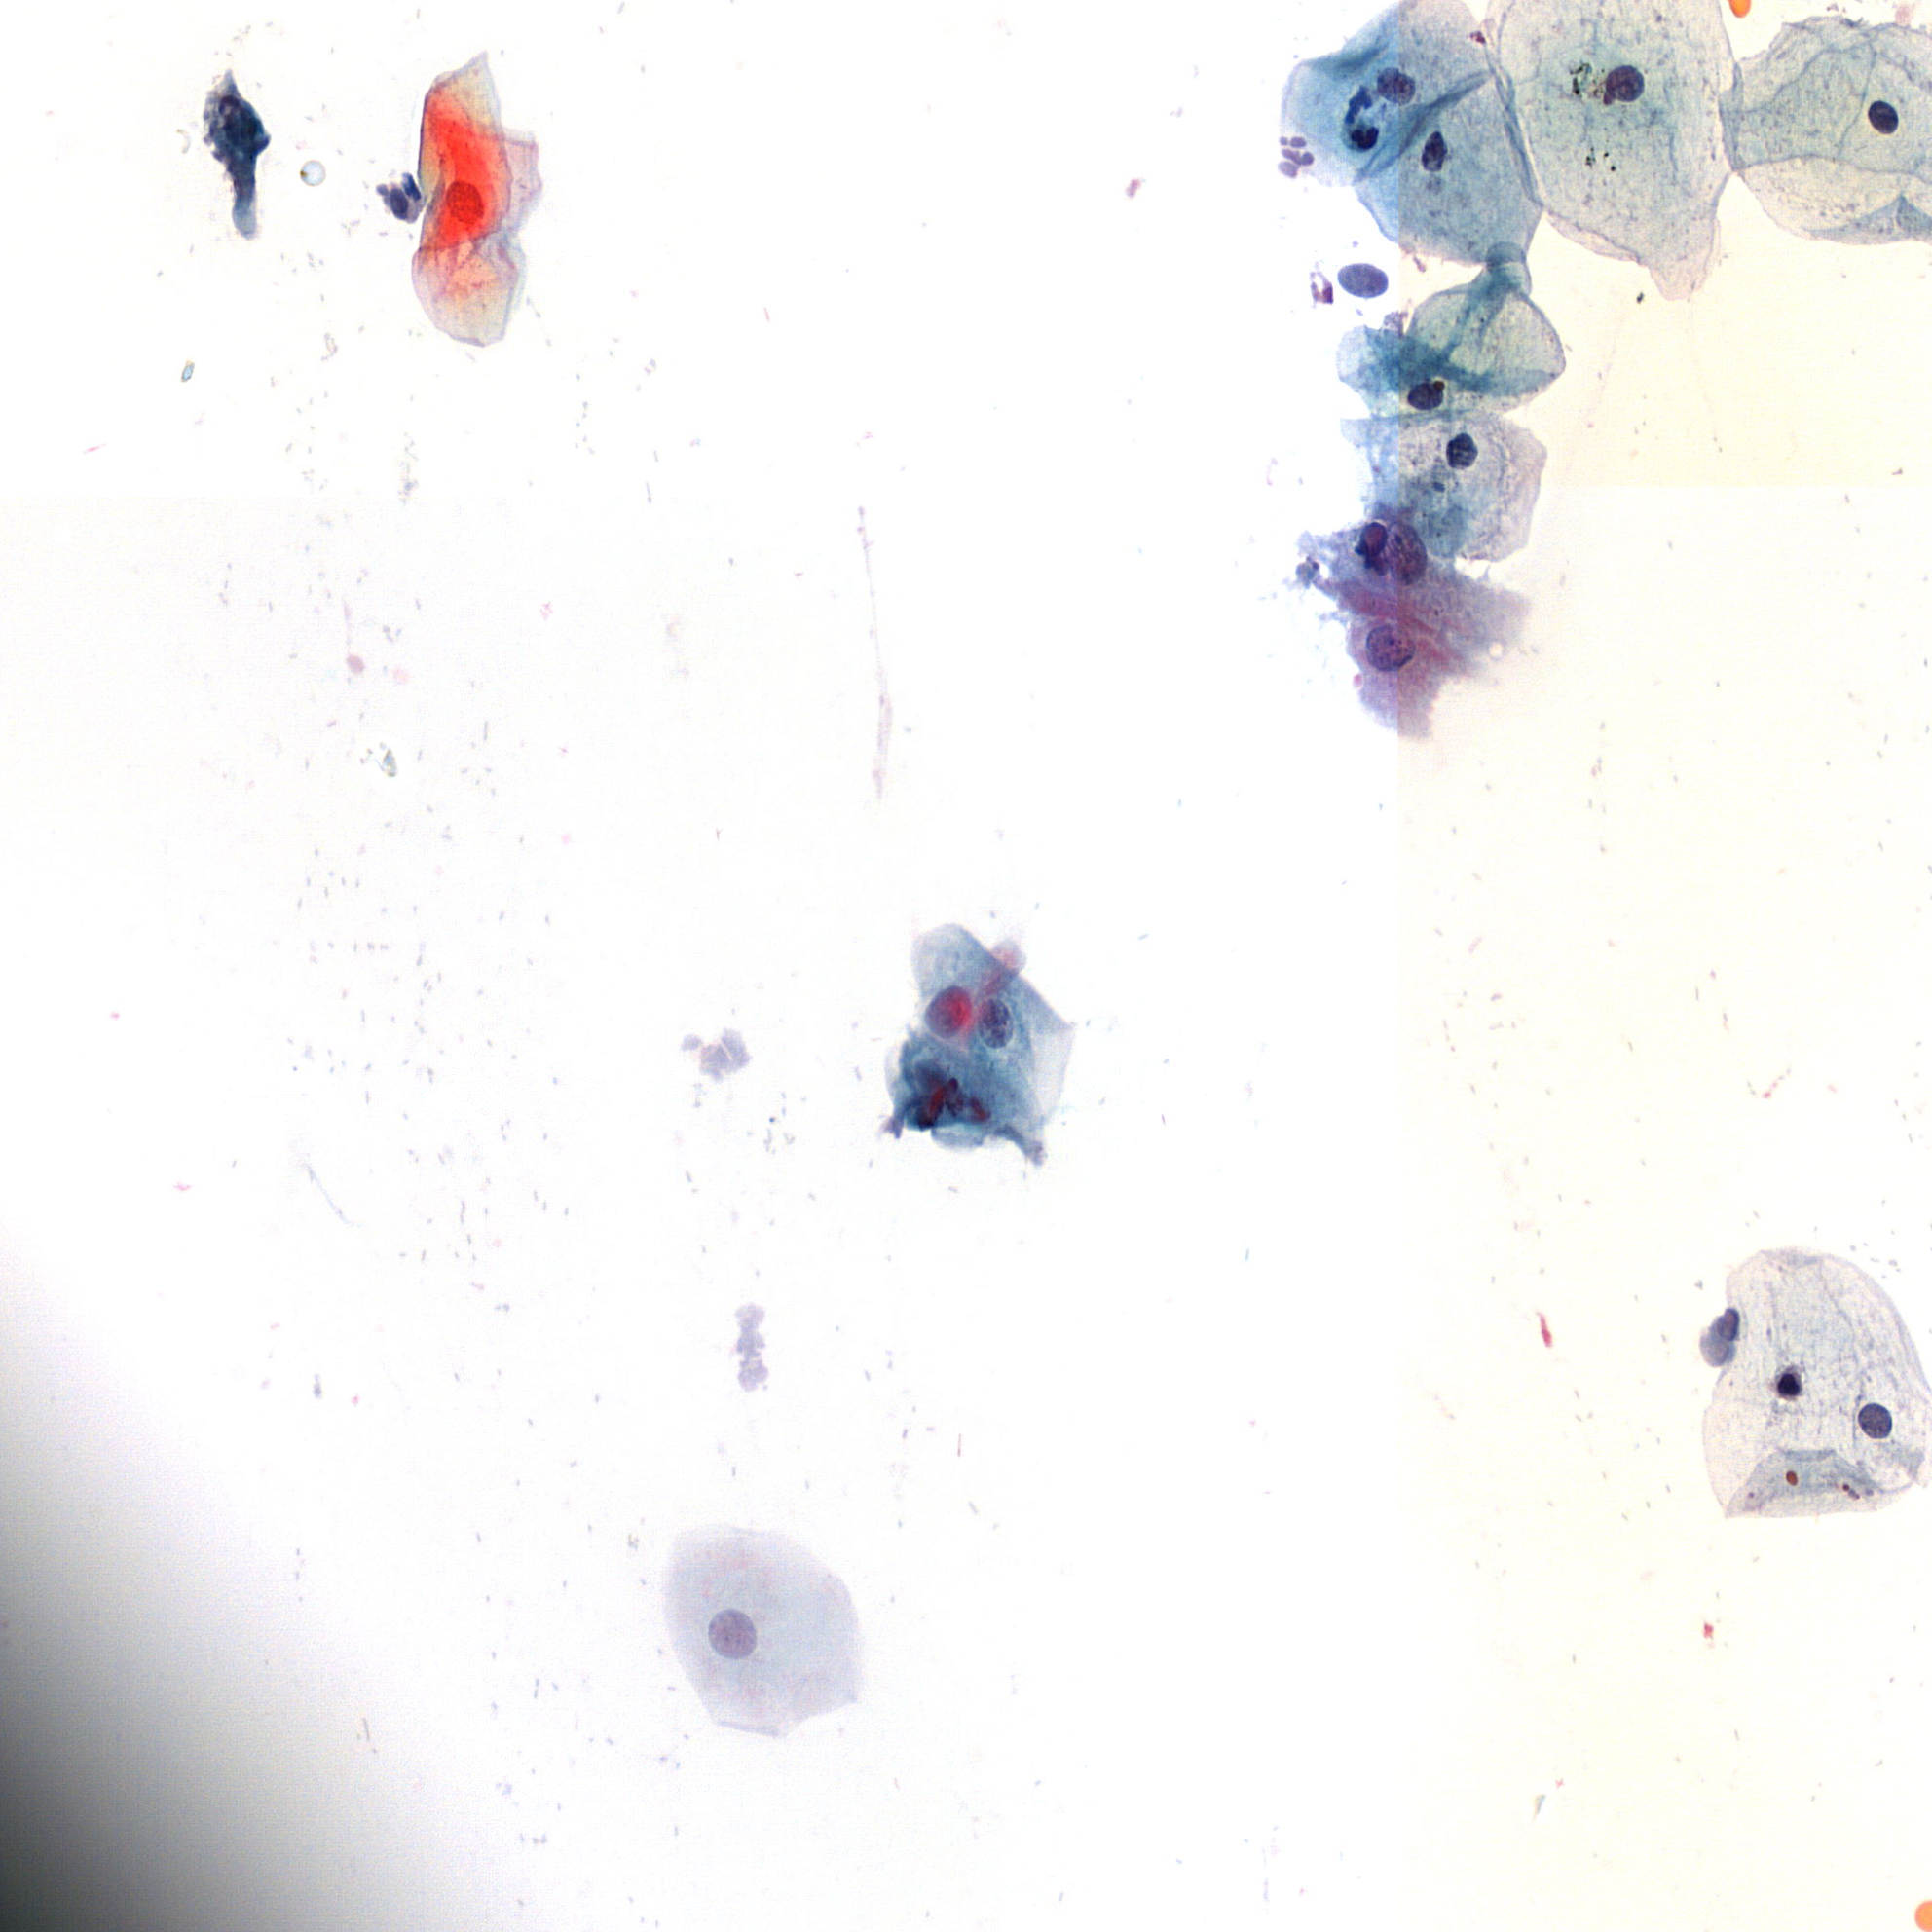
Cervical cytology (conventional smear), Papanicolaou stain.
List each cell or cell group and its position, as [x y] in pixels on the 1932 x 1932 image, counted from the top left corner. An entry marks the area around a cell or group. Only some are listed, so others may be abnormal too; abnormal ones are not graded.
Negative for intraepithelial lesion or malignancy (NILM) at [468 213]